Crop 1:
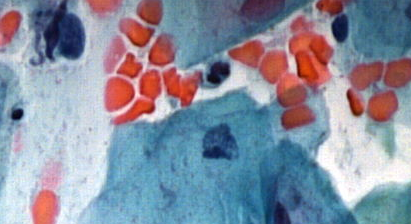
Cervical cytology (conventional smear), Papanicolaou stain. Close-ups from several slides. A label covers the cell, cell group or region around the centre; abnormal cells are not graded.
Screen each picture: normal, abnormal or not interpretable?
Seen here: normal, NILM.
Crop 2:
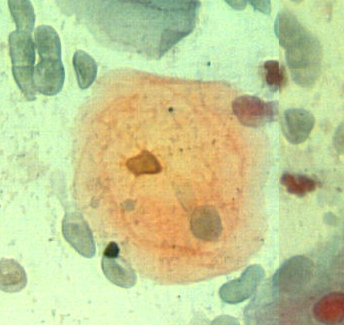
Read as normal, NILM.
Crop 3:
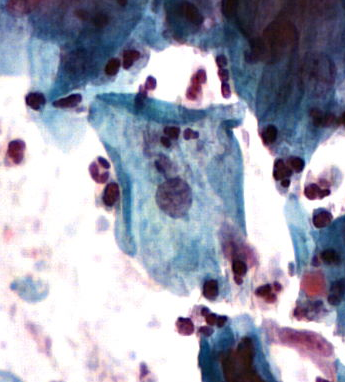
Normal, NILM.
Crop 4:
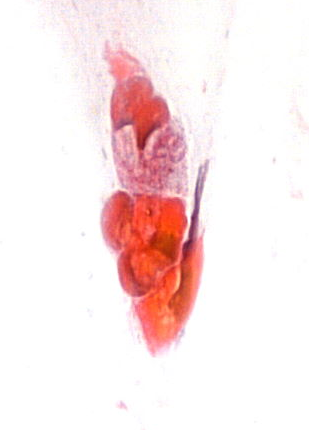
Read as normal, NILM.
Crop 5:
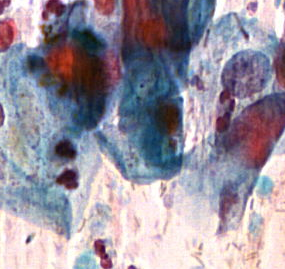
Abnormal cells (epithelial cell abnormality).